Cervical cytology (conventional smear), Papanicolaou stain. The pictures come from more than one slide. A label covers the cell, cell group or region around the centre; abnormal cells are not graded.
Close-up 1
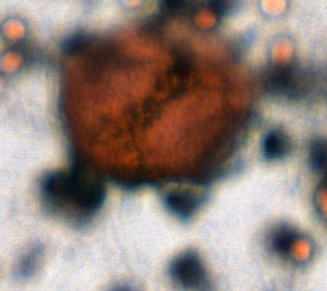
Read as unsuitable for assessment.
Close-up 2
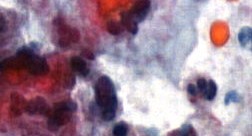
Read as unsuitable for assessment.